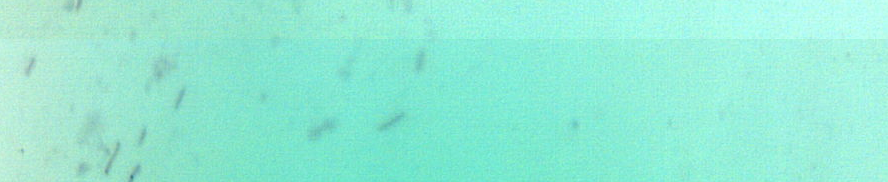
Conventional Pap smear, Papanicolaou stain, scanned with a 20x objective.
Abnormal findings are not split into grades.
Screening result: unsuitable for assessment